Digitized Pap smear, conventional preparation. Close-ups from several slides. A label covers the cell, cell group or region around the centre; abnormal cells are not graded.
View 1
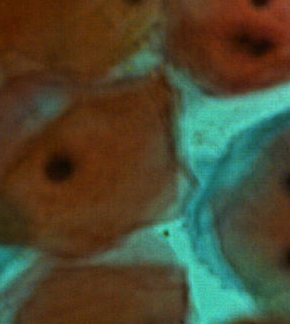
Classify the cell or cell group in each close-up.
Read as no epithelial abnormality (NILM).
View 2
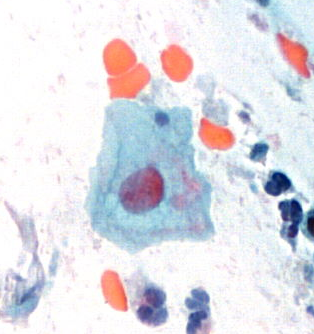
Classified as epithelial cell abnormality.
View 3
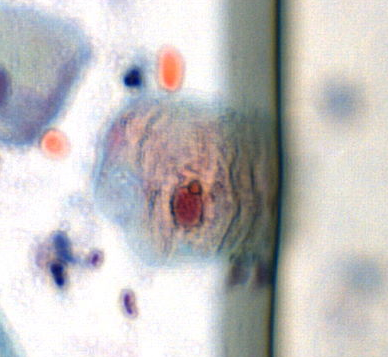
Read as not interpretable.
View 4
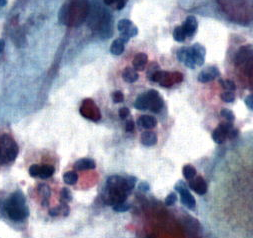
Read as not interpretable.